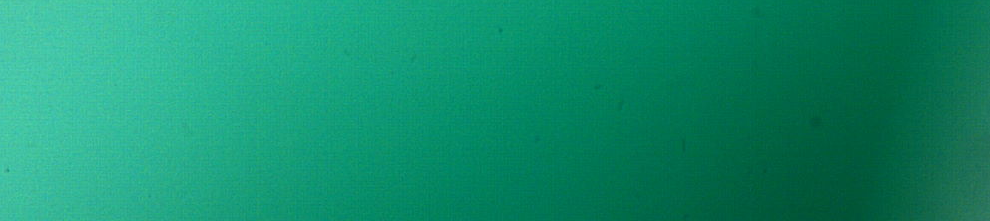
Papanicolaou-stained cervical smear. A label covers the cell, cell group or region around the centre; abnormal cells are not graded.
Seen here: not suitable for evaluation.